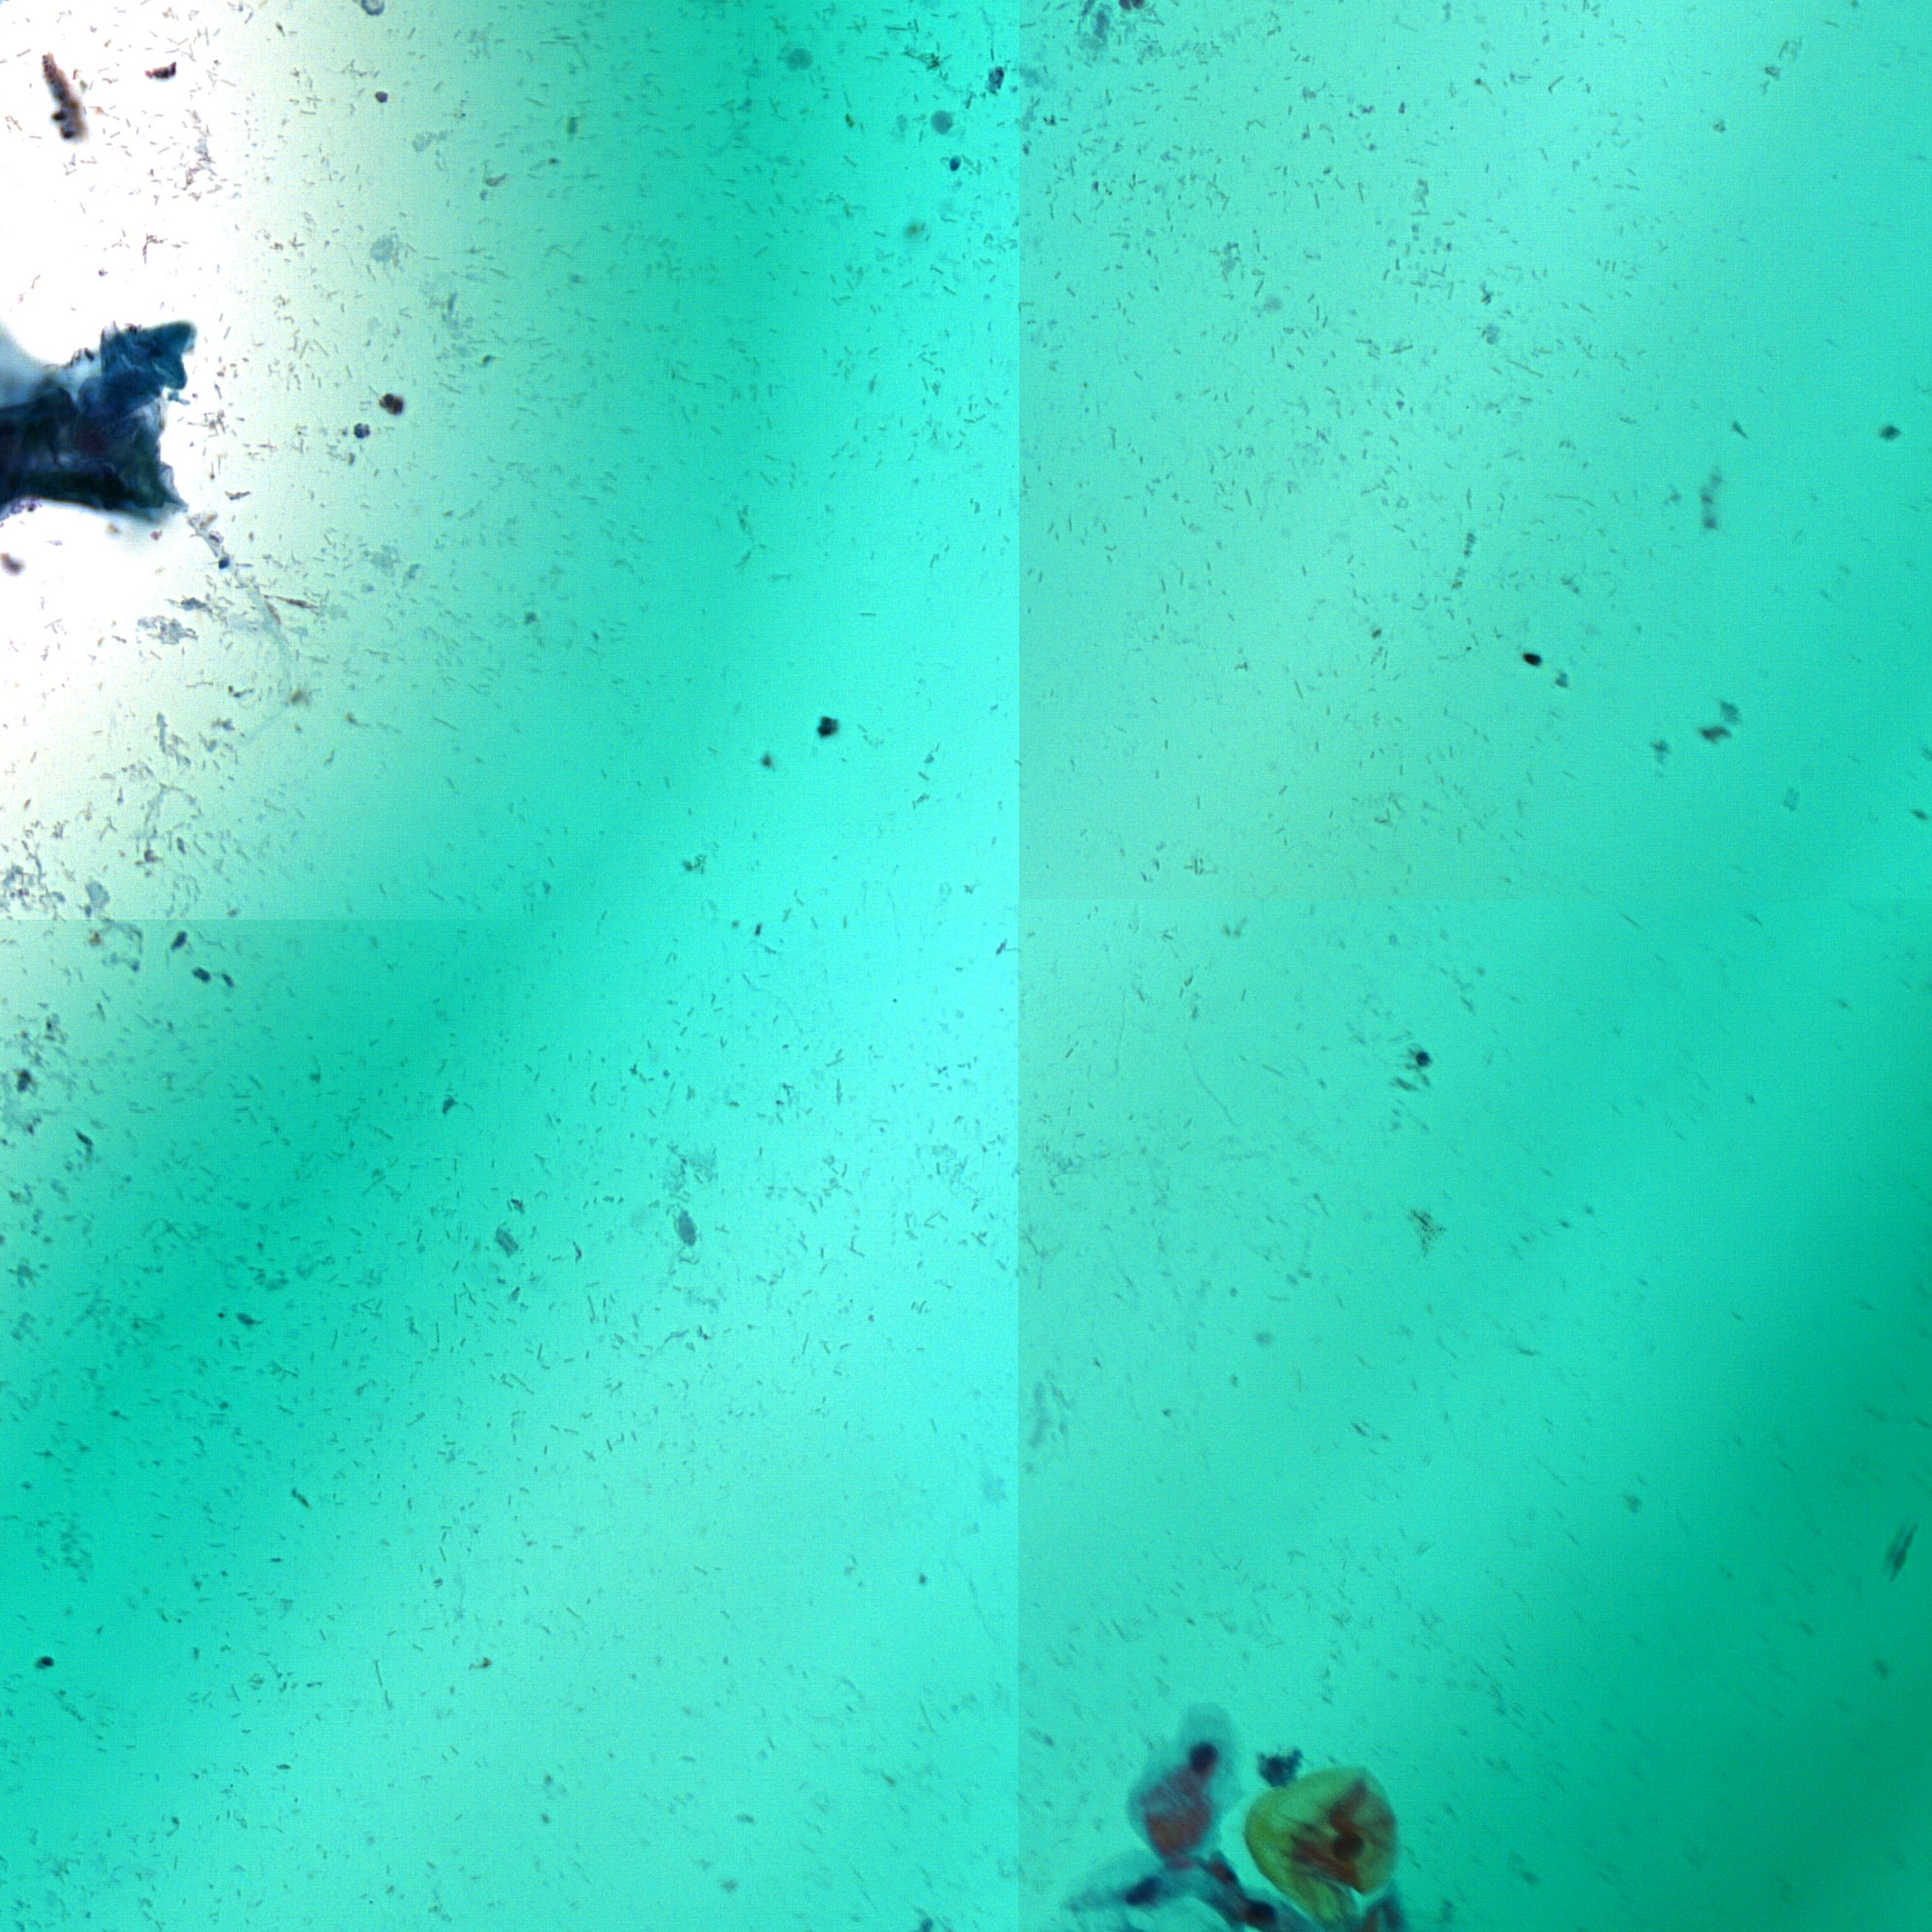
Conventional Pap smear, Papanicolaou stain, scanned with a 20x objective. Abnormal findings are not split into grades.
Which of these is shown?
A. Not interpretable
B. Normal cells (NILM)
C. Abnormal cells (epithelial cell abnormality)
A. Not interpretable